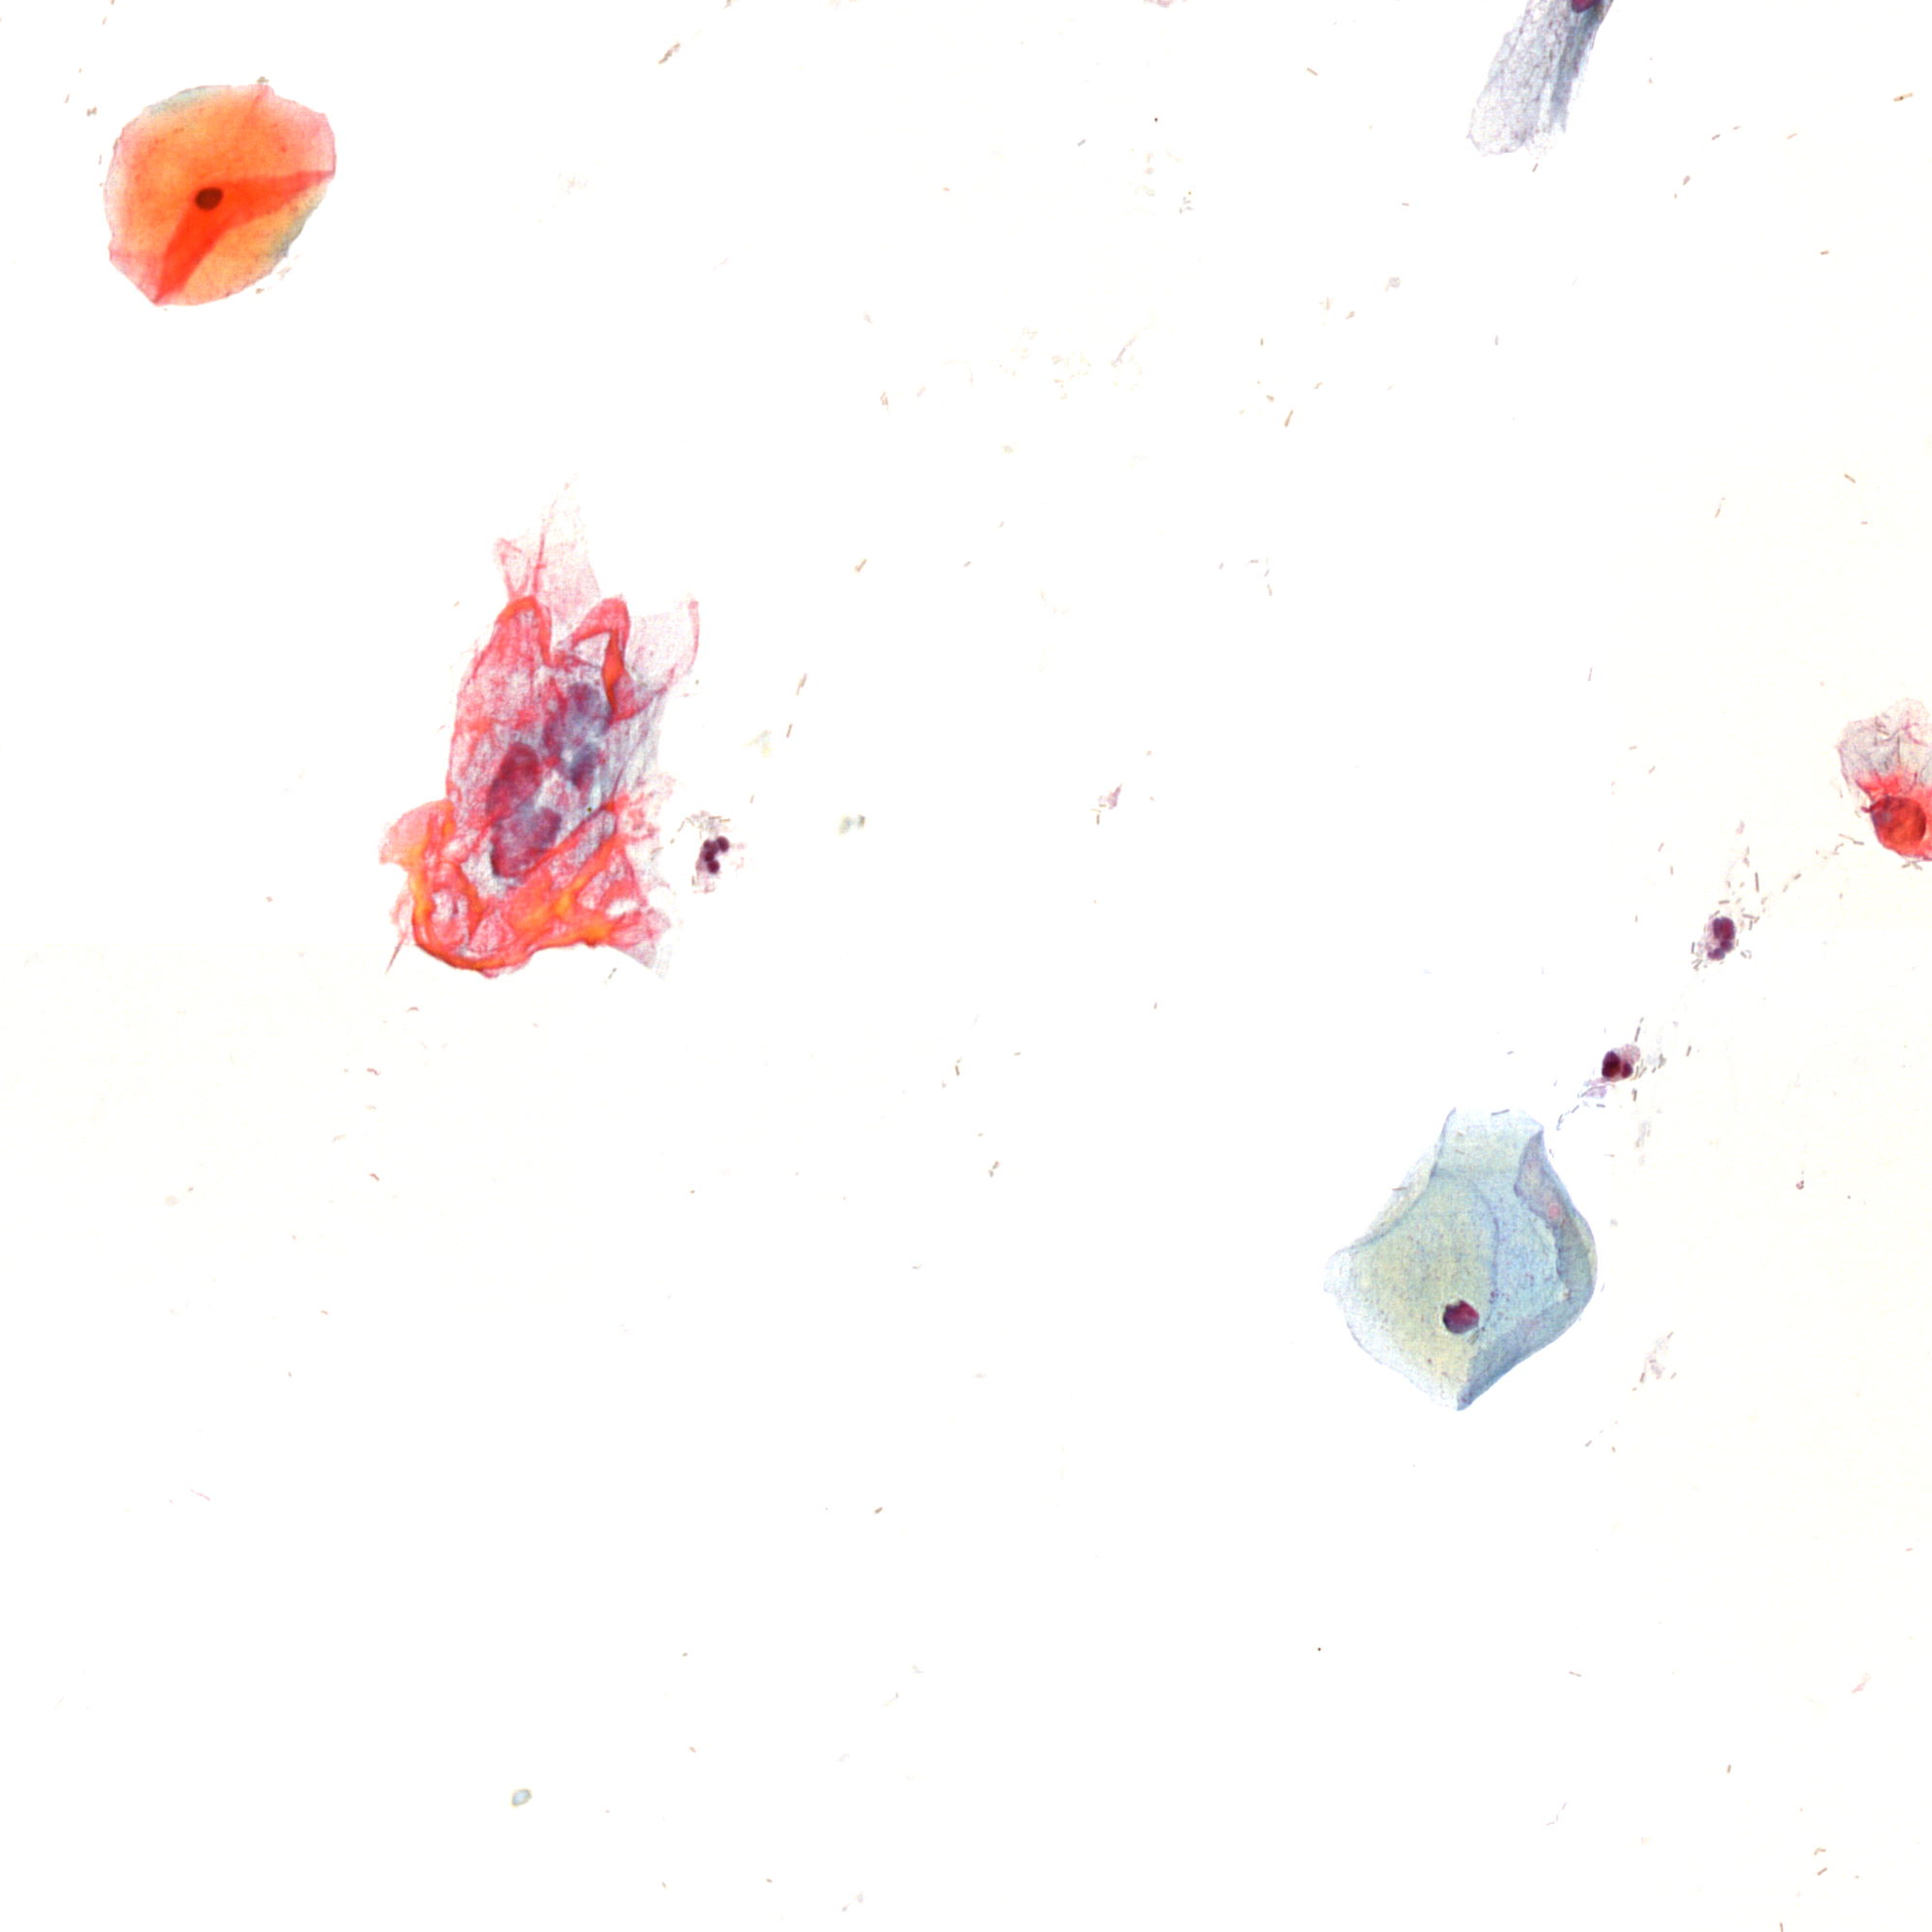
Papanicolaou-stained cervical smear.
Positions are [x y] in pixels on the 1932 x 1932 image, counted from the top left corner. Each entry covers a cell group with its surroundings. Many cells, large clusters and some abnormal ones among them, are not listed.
Abnormal epithelial cells: [1890 787]; [519 901]
Normal cells (NILM): [224 198]; [1526 1254]